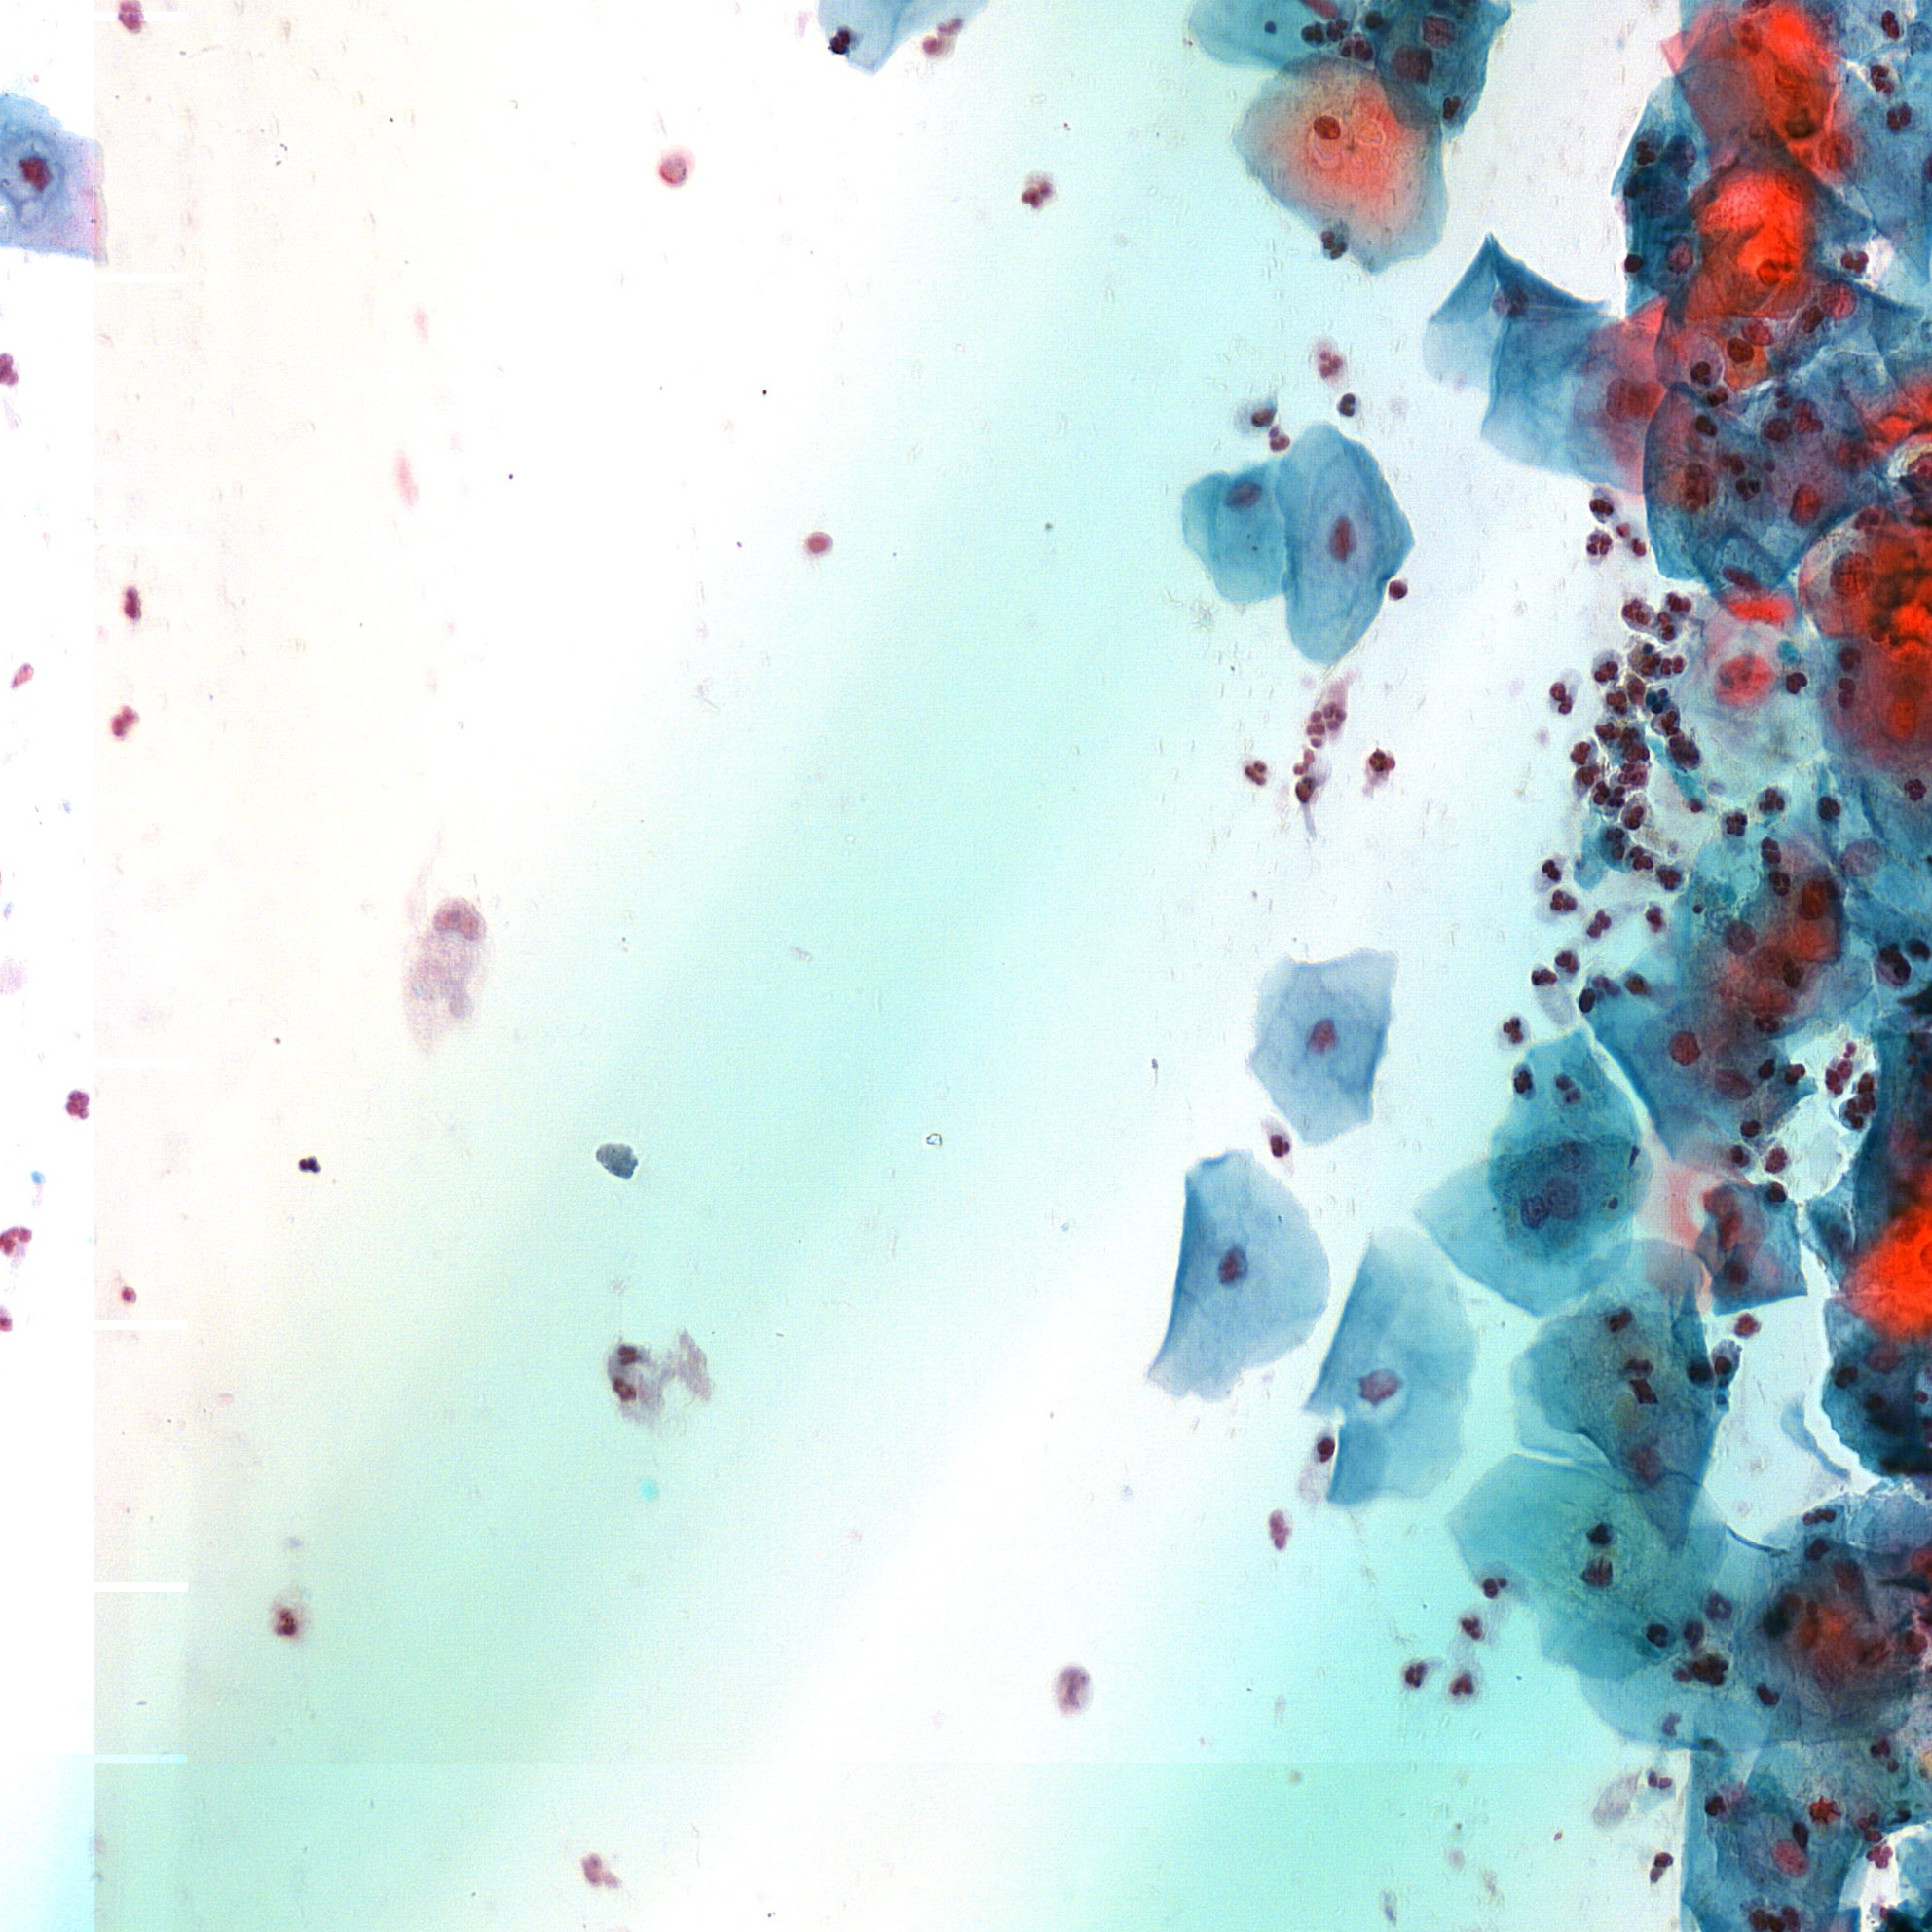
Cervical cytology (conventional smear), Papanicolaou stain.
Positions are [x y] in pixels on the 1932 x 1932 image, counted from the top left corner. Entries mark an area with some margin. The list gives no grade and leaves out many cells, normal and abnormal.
1. Normal, NILM: [1323 1047]
2. Normal, NILM: [1242 1273]